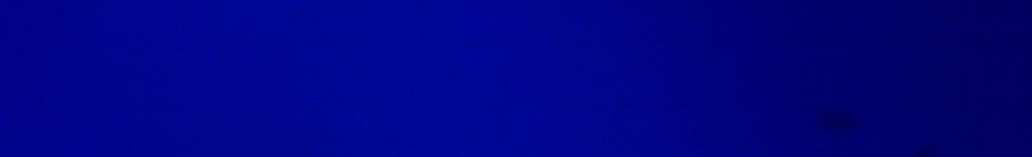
Digitized Pap smear, conventional preparation.
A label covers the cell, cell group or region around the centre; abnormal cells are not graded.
Classified as not interpretable.